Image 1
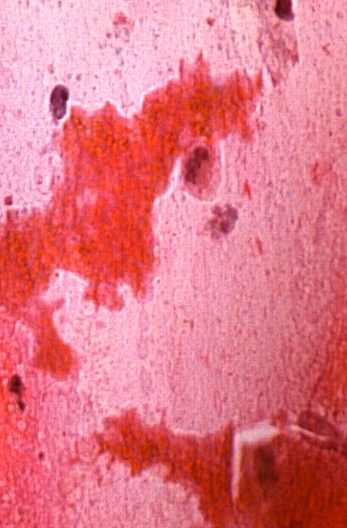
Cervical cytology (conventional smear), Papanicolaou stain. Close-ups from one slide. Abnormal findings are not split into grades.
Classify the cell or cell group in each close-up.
Not suitable for evaluation.
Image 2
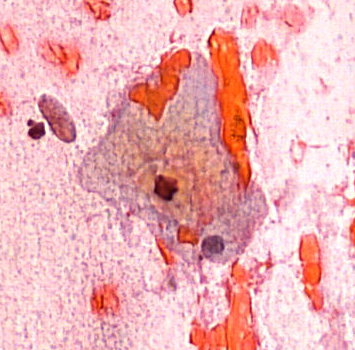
Interpretation: no epithelial abnormality (NILM).
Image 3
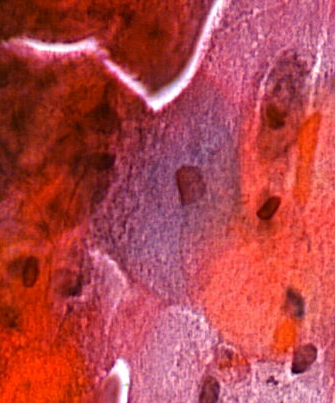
Not suitable for evaluation.
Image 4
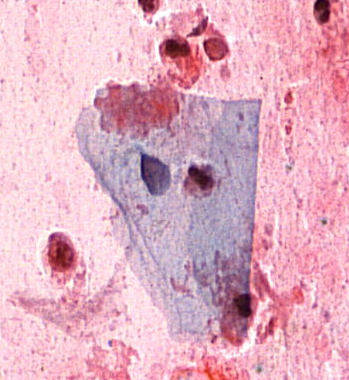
No epithelial abnormality (NILM).